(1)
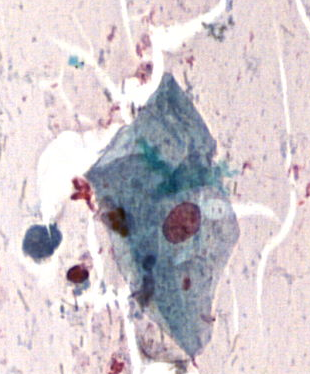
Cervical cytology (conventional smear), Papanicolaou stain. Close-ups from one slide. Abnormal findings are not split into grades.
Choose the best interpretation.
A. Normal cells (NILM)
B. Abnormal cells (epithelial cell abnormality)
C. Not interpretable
A. Normal cells (NILM)
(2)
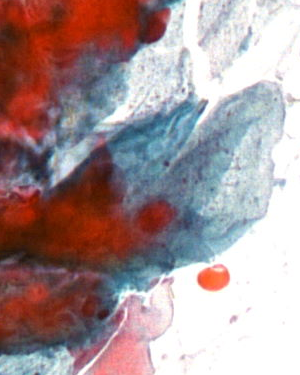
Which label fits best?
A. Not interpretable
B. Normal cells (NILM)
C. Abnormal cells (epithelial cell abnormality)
B. Normal cells (NILM)
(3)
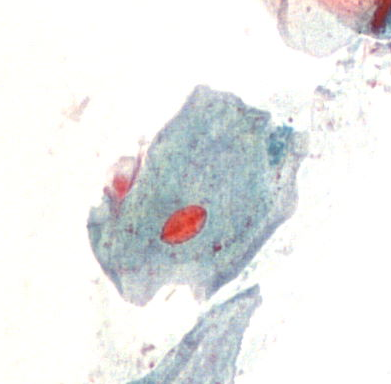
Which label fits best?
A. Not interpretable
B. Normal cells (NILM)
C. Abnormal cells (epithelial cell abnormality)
B. Normal cells (NILM)